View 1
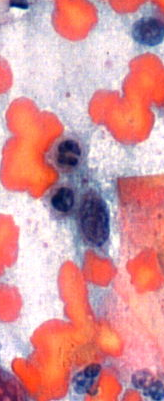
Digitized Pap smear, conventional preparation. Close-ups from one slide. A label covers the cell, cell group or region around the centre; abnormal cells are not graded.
{"screening_result": "abnormal cells (epithelial cell abnormality)"}
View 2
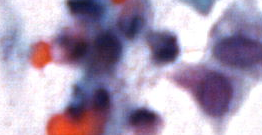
{"screening_result": "abnormal cells (epithelial cell abnormality)"}
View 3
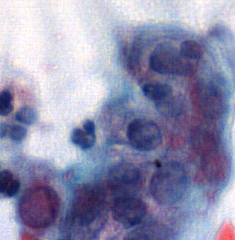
{"screening_result": "abnormal cells (epithelial cell abnormality)"}